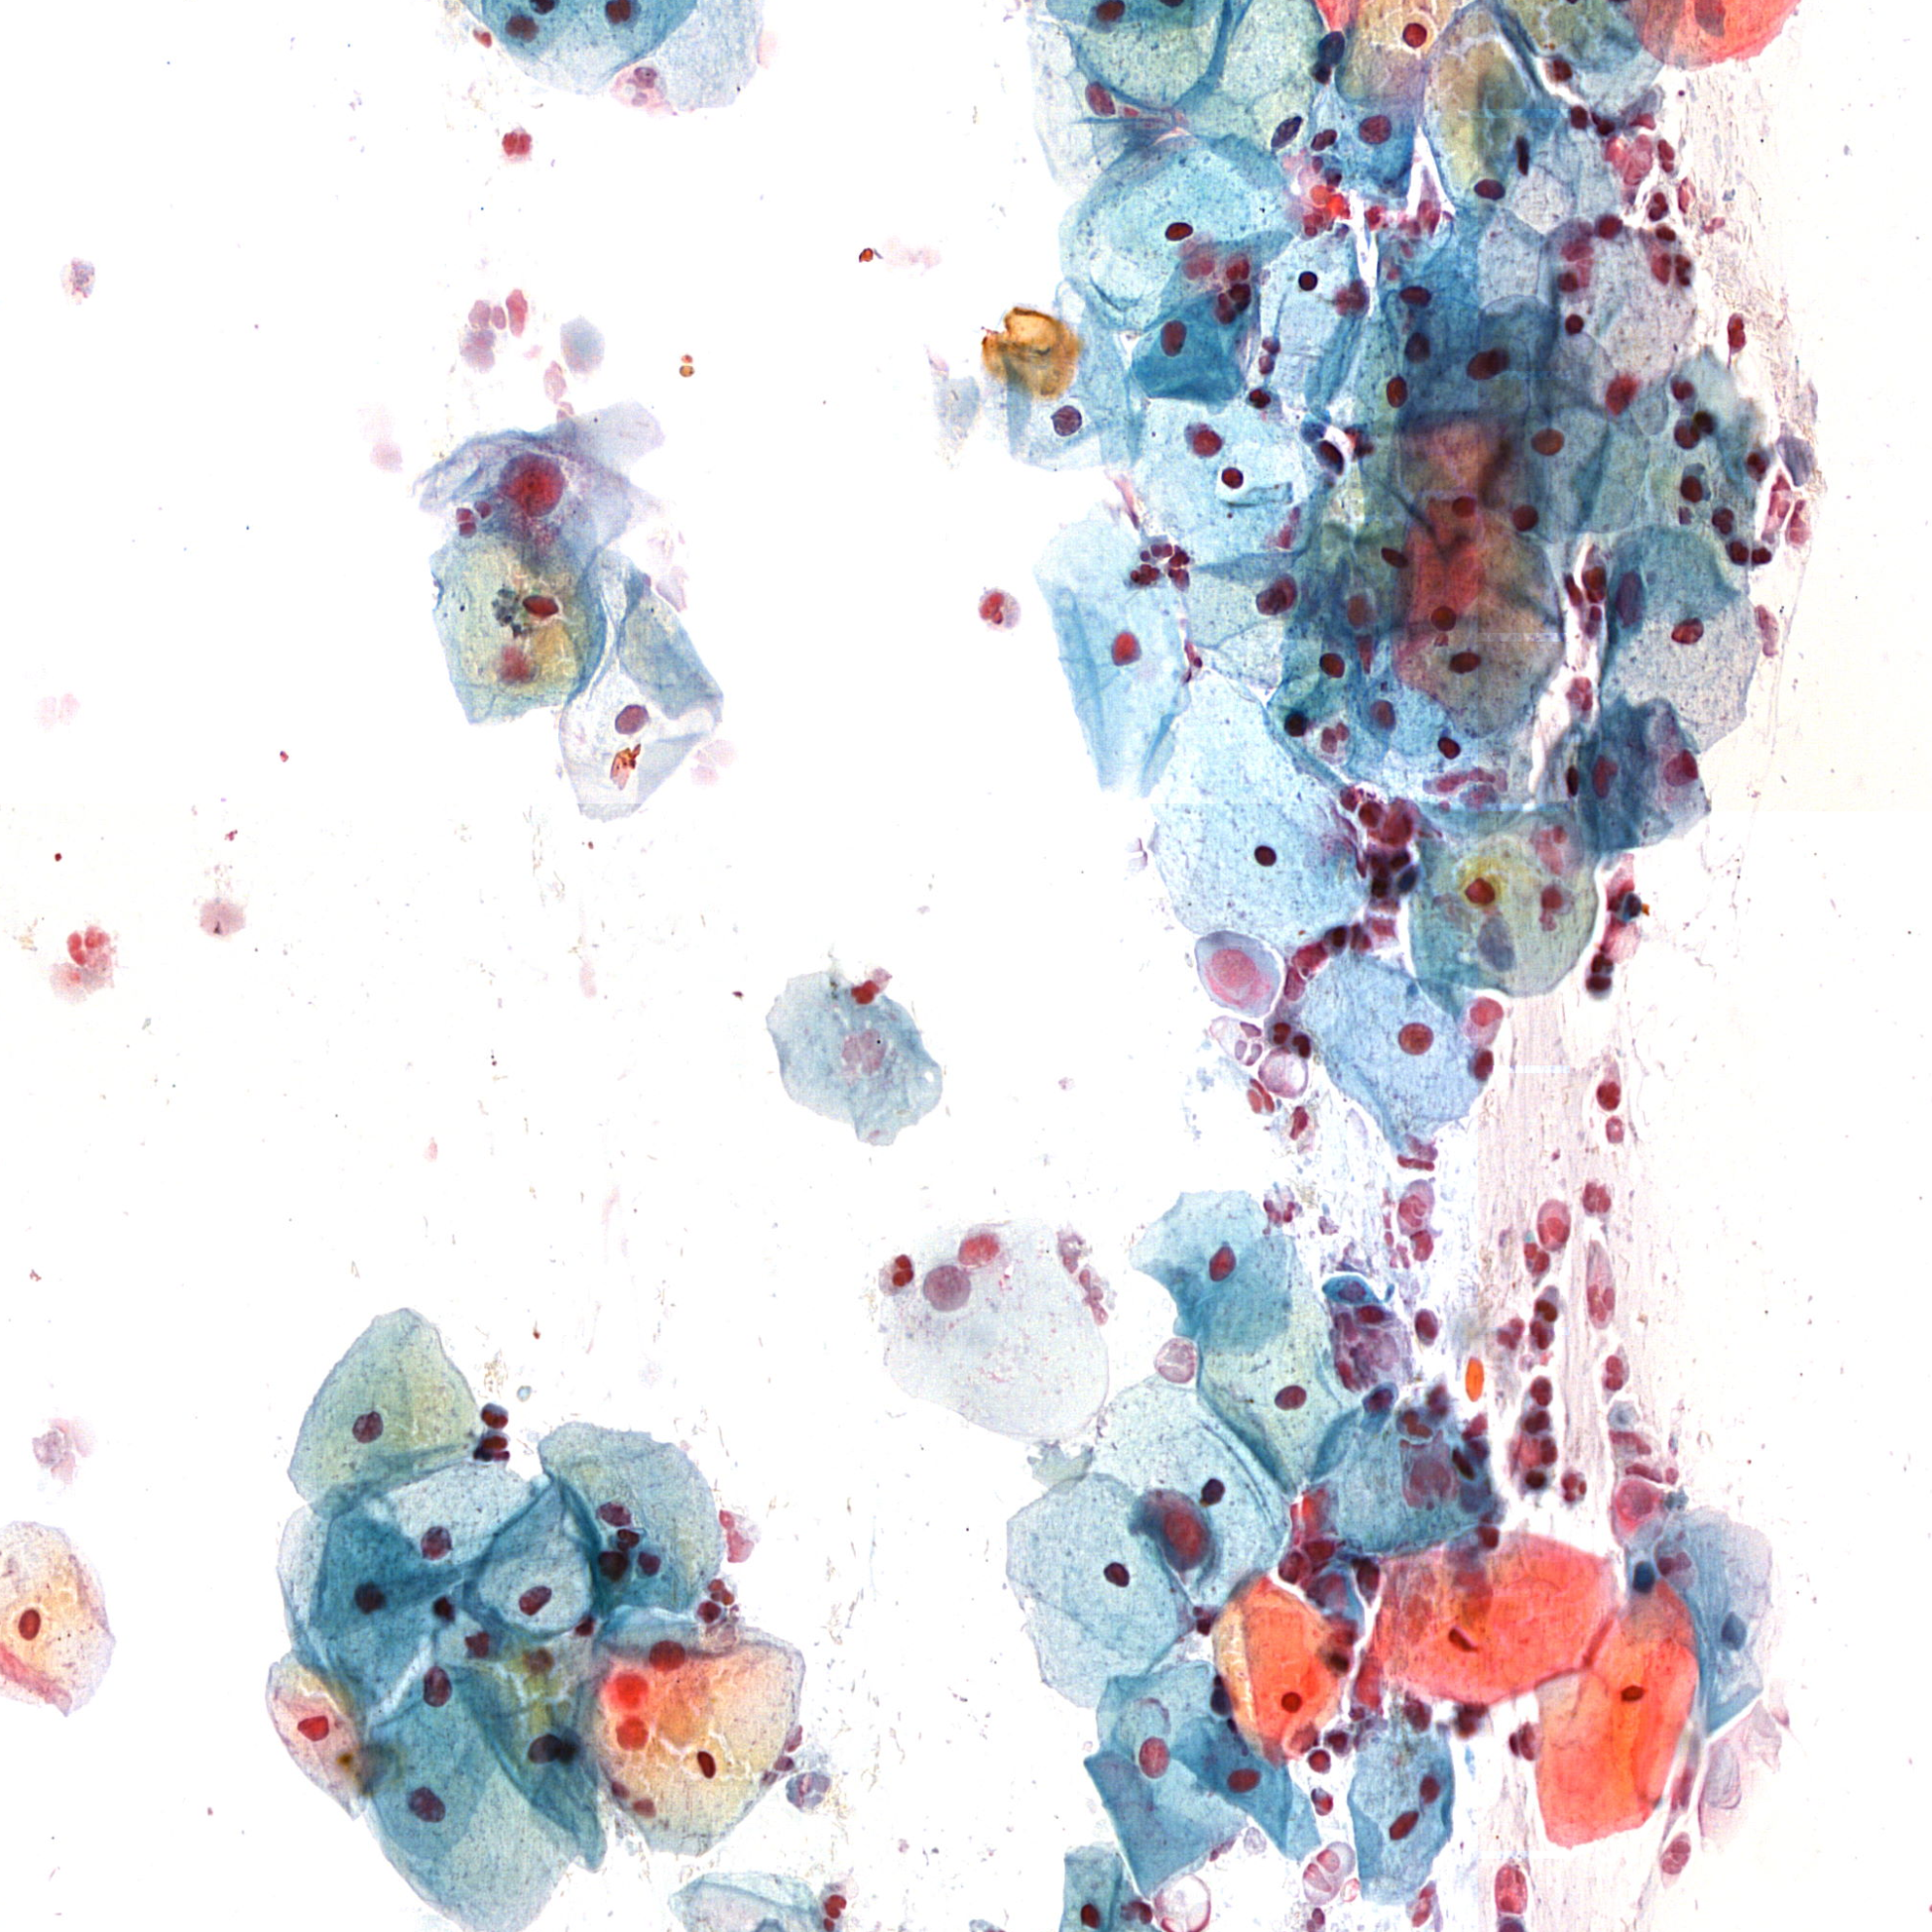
Digitized Pap smear, conventional preparation.
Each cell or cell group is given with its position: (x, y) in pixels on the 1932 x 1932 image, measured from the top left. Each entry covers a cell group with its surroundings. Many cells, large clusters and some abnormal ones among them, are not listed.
Abnormal cells (epithelial cell abnormality): (1263, 880); (1398, 1023)
Negative for intraepithelial lesion or malignancy (NILM): (1376, 22); (1371, 126); (1662, 570); (539, 633); (1619, 779); (1229, 1269); (1399, 1478); (599, 1519); (46, 1635); (689, 1743); (1403, 1789)